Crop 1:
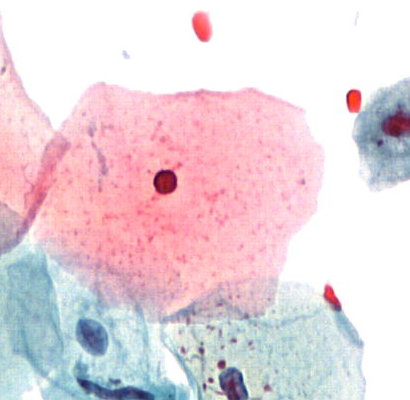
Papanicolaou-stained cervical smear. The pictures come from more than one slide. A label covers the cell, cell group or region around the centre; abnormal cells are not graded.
Classified as negative for intraepithelial lesion or malignancy (NILM).
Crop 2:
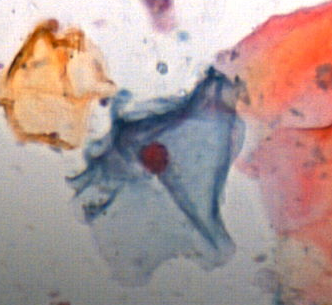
Negative for intraepithelial lesion or malignancy (NILM).
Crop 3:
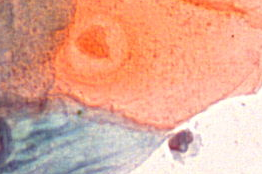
Interpretation: negative for intraepithelial lesion or malignancy (NILM).
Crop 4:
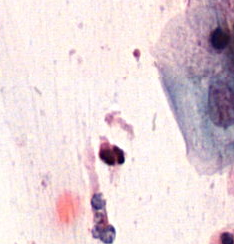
Classified as unsuitable for assessment.
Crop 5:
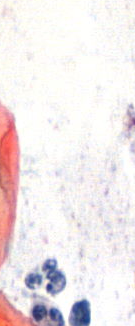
Classified as unsuitable for assessment.
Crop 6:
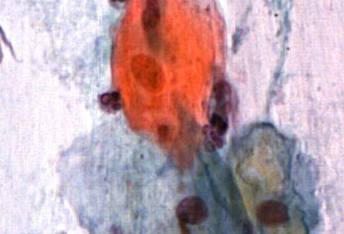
Seen here: negative for intraepithelial lesion or malignancy (NILM).